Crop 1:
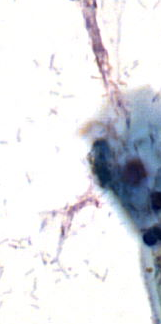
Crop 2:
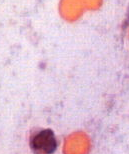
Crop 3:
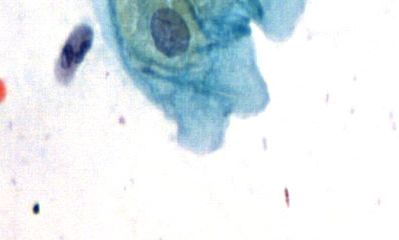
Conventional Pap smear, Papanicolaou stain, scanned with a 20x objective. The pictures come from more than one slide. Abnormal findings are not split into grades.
Crop 1: not suitable for evaluation
Crop 2: not suitable for evaluation
Crop 3: not suitable for evaluation